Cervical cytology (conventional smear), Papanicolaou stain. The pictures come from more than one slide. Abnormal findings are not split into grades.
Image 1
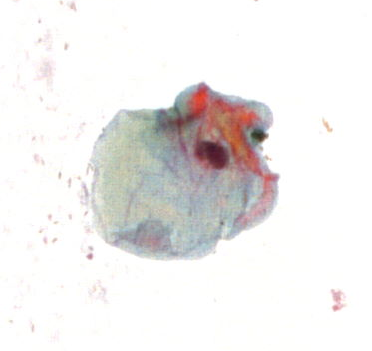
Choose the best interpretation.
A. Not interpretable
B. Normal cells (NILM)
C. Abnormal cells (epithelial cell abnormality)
B. Normal cells (NILM)
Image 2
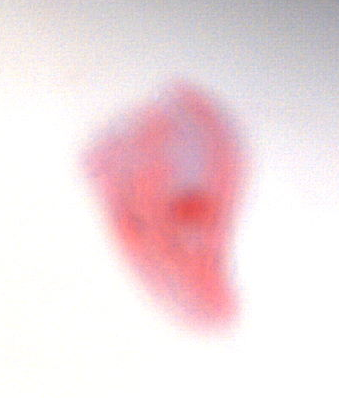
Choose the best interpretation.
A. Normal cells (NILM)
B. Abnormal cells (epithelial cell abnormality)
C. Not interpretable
C. Not interpretable
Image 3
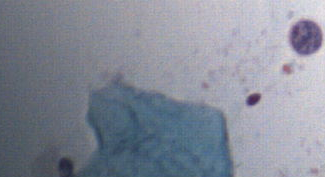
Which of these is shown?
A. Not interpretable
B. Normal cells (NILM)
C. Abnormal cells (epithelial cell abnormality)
A. Not interpretable